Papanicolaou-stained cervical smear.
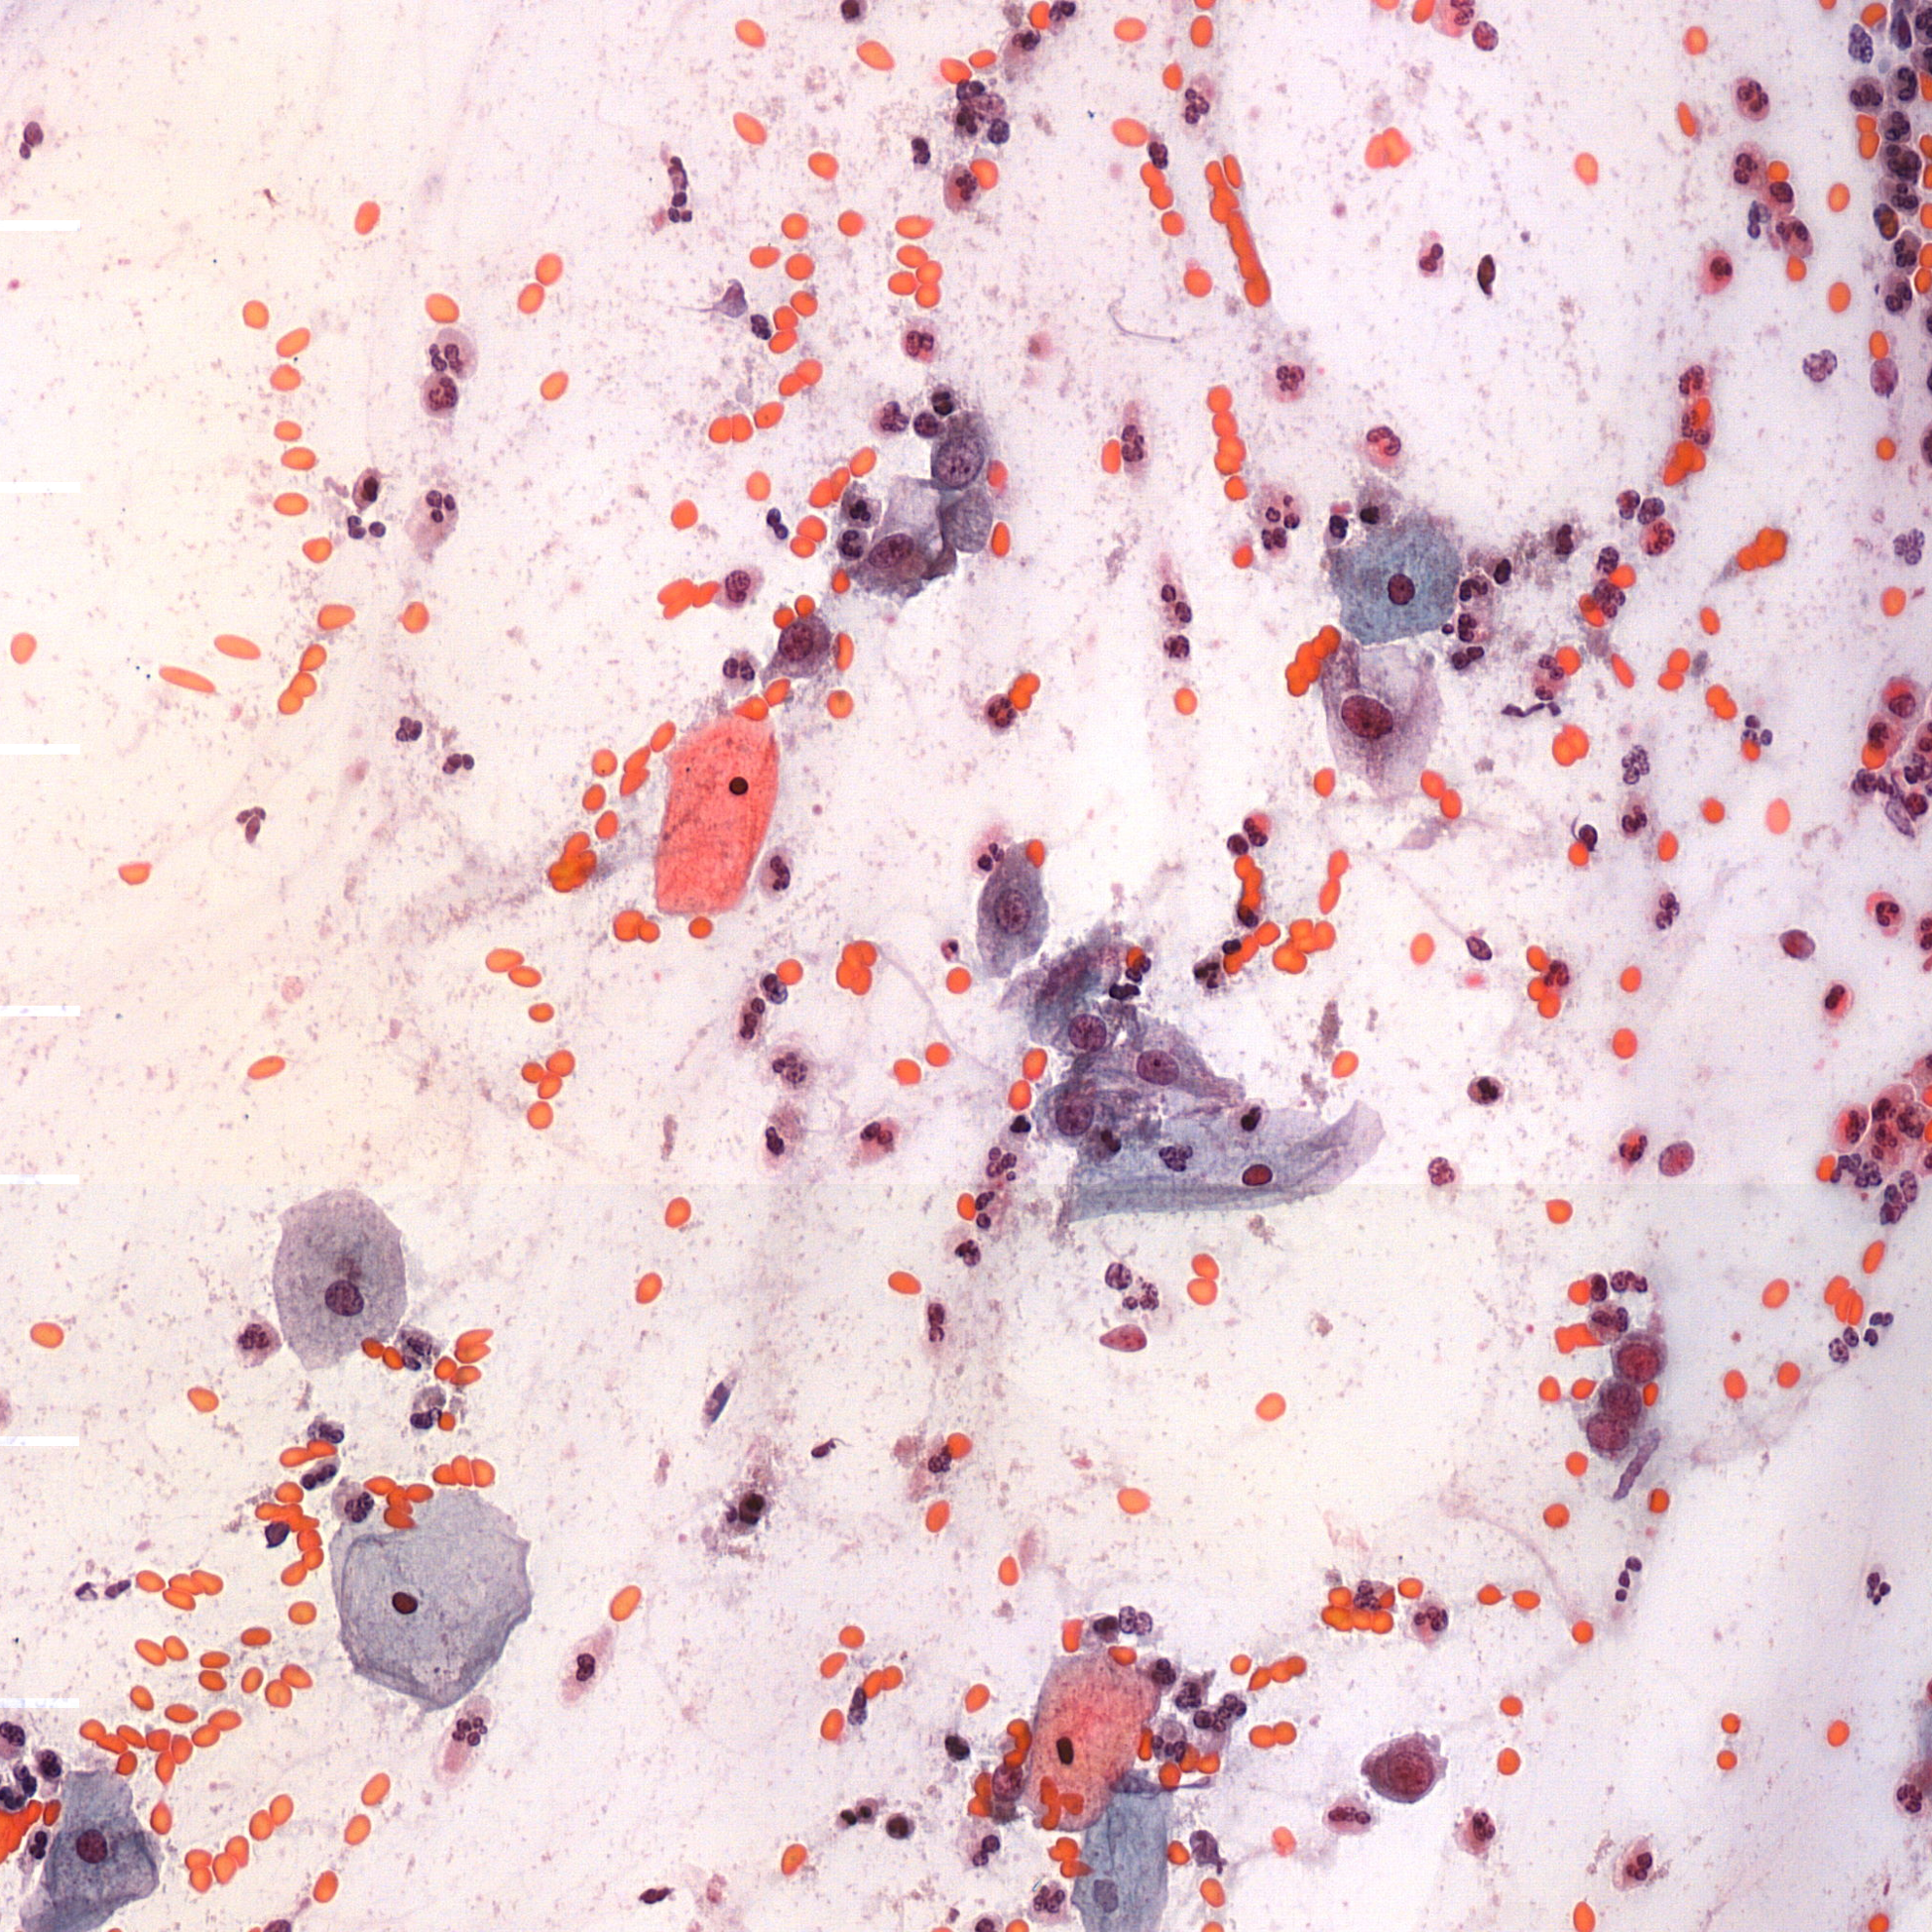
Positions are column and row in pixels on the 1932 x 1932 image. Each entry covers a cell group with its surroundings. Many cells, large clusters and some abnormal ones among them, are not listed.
Negative for intraepithelial lesion or malignancy (NILM): column 752, row 790; column 421, row 1596; column 1132, row 1743